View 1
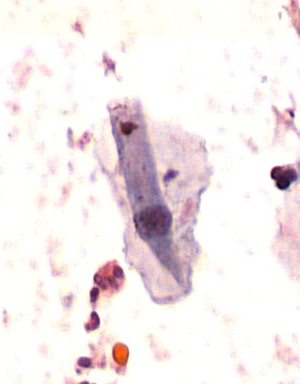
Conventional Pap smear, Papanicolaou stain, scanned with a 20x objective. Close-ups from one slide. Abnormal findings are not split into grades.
Seen here: normal cells (NILM).
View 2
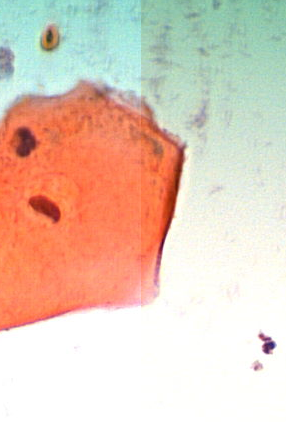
Interpretation: normal cells (NILM).
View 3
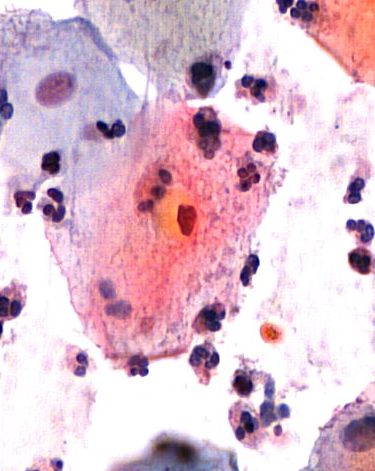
Normal cells (NILM).
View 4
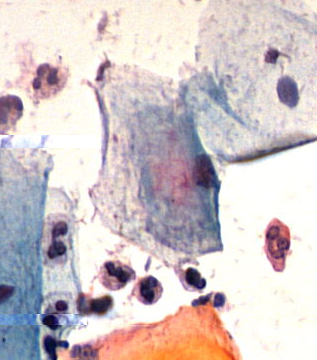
Read as normal cells (NILM).
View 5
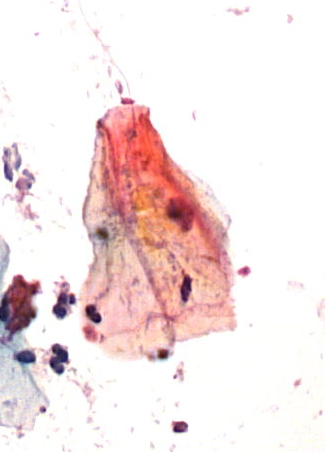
Normal cells (NILM).
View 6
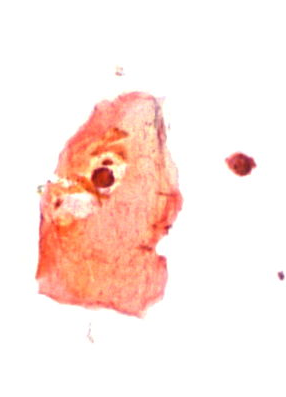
Normal cells (NILM).